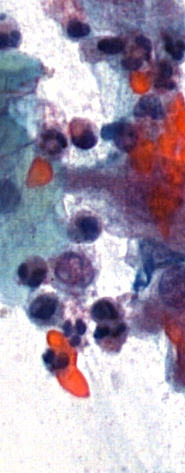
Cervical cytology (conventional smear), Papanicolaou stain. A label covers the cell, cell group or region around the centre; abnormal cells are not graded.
Screening result: abnormal cells (epithelial cell abnormality)